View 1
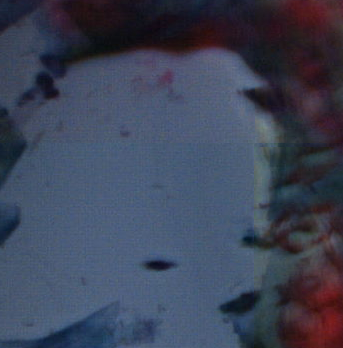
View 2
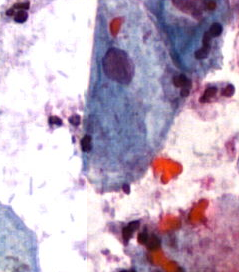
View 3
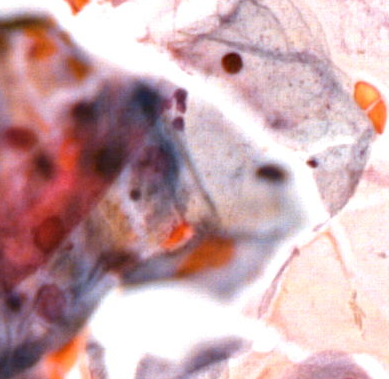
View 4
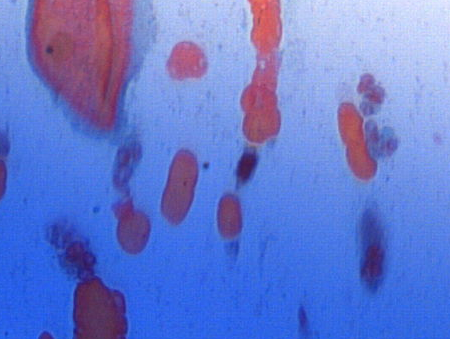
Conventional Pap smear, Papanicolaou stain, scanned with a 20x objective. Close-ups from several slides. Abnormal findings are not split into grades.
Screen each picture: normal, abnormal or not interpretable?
View 1: not suitable for evaluation
View 2: negative for intraepithelial lesion or malignancy (NILM)
View 3: not suitable for evaluation
View 4: not suitable for evaluation